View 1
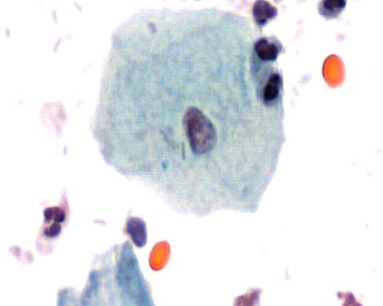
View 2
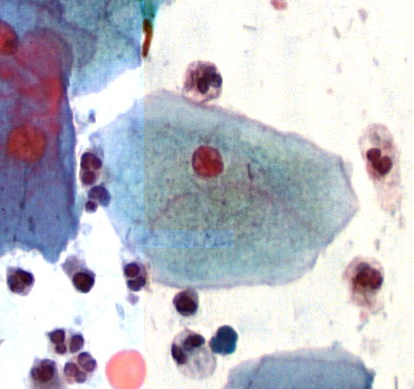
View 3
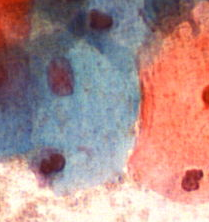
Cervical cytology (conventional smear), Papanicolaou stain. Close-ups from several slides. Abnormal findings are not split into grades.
View 1: normal, NILM
View 2: normal, NILM
View 3: normal, NILM